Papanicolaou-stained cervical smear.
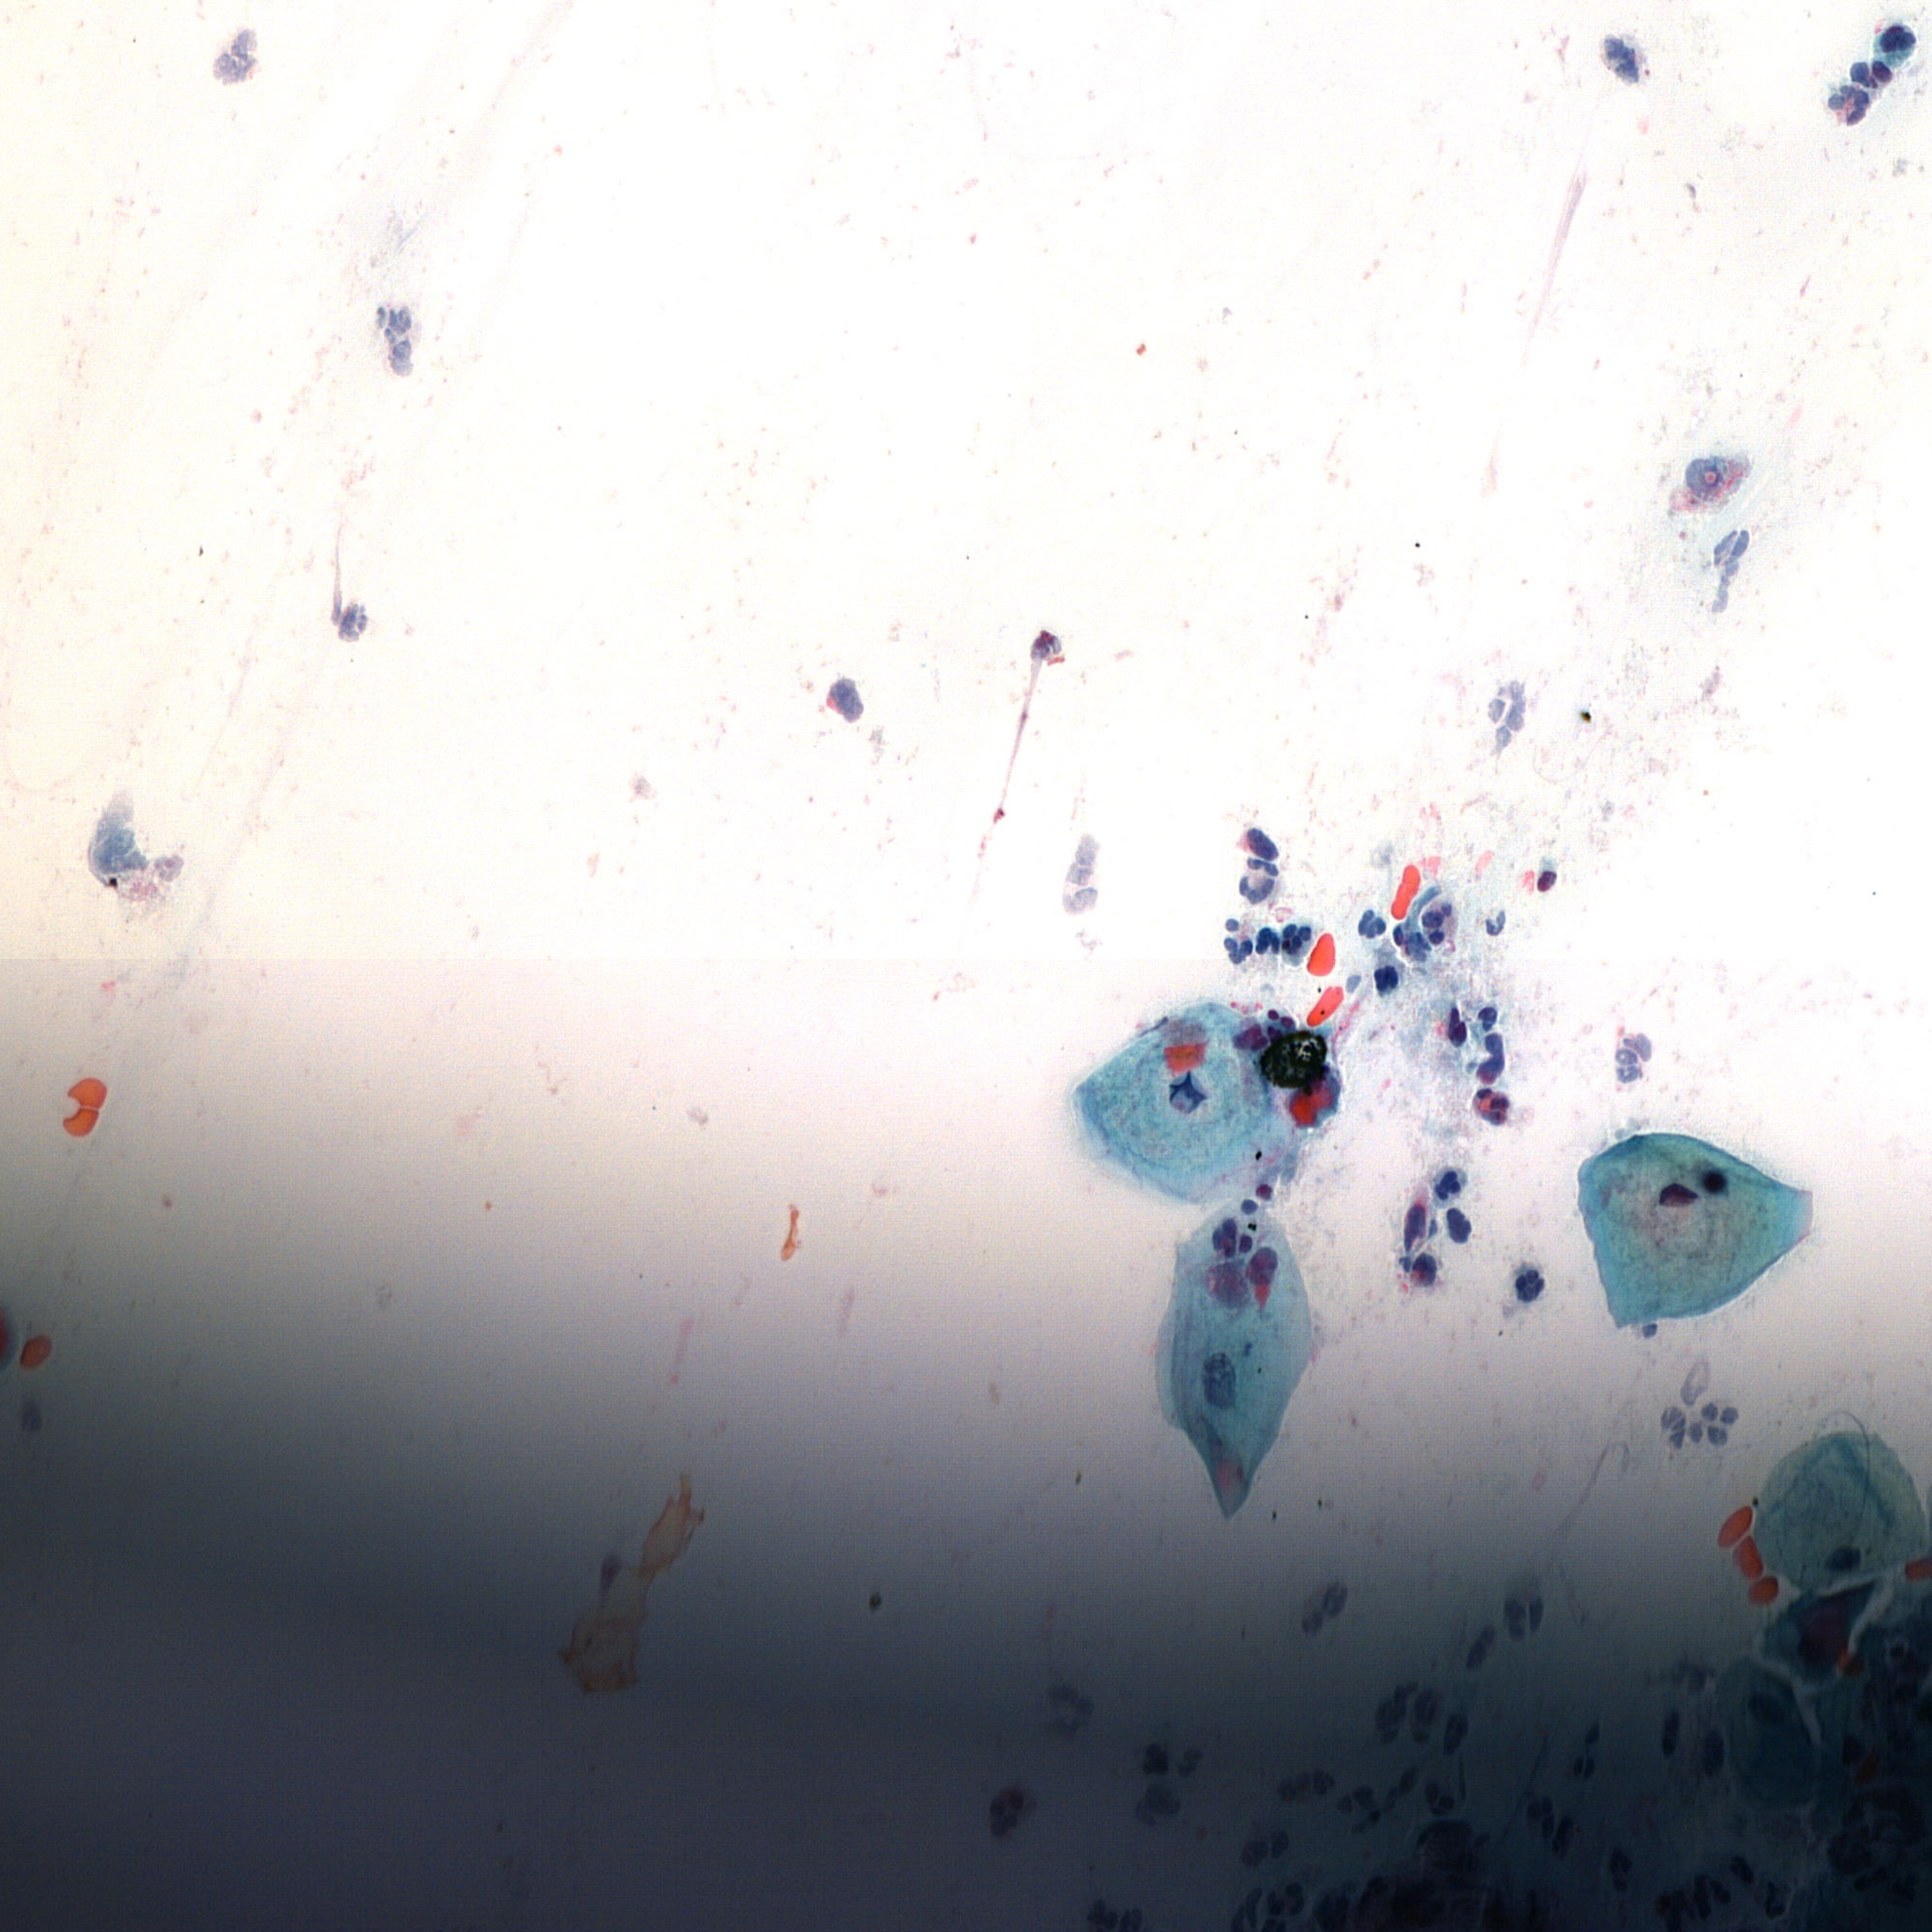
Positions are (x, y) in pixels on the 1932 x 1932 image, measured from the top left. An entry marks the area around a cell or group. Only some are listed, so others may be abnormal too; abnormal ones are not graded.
1. No epithelial abnormality (NILM): (1183, 1100)
2. No epithelial abnormality (NILM): (1687, 1234)
3. No epithelial abnormality (NILM): (1834, 1509)